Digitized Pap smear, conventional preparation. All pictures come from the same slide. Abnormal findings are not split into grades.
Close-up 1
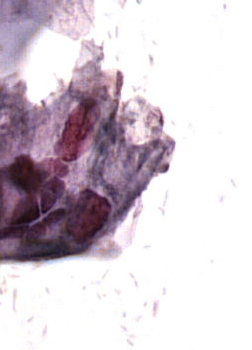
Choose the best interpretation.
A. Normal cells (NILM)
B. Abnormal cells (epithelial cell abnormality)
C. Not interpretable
B. Abnormal cells (epithelial cell abnormality)
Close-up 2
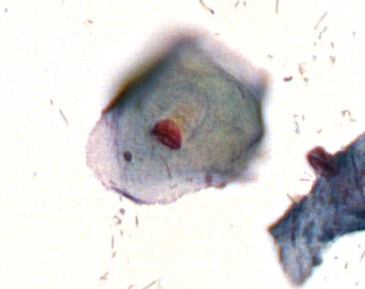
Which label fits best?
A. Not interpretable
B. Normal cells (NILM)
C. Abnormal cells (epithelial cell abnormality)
B. Normal cells (NILM)
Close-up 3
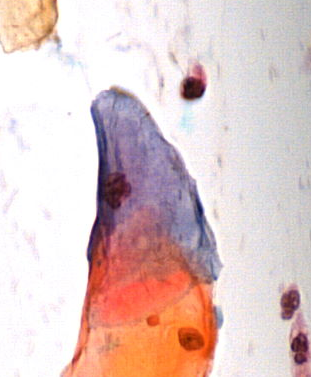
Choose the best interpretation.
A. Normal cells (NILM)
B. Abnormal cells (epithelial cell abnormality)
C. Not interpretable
A. Normal cells (NILM)